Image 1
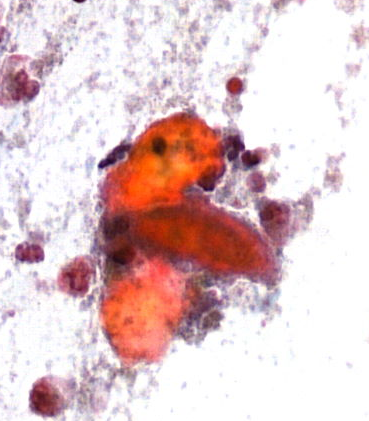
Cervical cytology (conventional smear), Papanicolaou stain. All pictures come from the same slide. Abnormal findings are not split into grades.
Interpretation: unsuitable for assessment.
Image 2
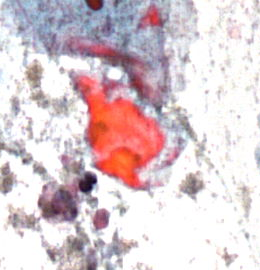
Unsuitable for assessment.
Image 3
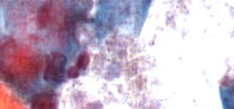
Classified as unsuitable for assessment.
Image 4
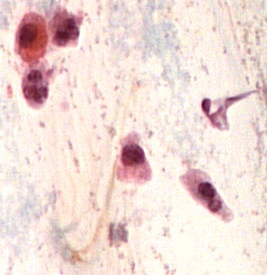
Unsuitable for assessment.
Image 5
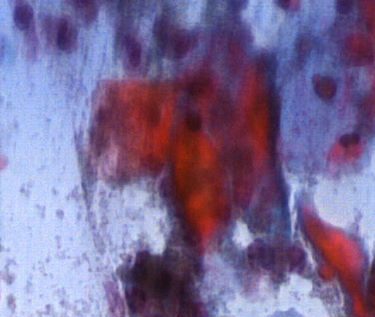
Unsuitable for assessment.
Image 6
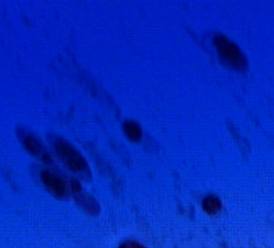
Interpretation: unsuitable for assessment.
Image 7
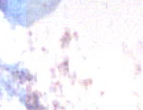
Interpretation: unsuitable for assessment.
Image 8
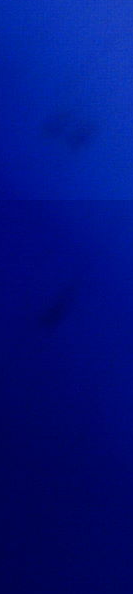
Classified as unsuitable for assessment.